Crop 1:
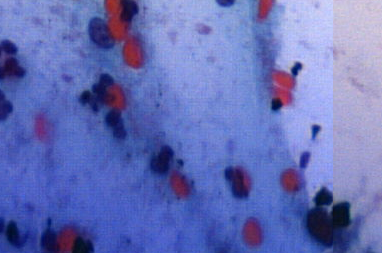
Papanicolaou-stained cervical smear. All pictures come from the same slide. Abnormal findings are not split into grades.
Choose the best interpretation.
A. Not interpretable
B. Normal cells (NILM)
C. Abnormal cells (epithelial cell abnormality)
A. Not interpretable
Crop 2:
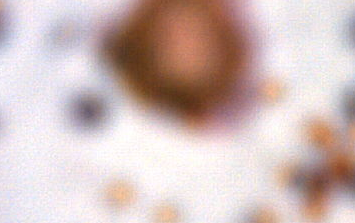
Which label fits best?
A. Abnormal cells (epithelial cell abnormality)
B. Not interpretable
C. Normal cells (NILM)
B. Not interpretable